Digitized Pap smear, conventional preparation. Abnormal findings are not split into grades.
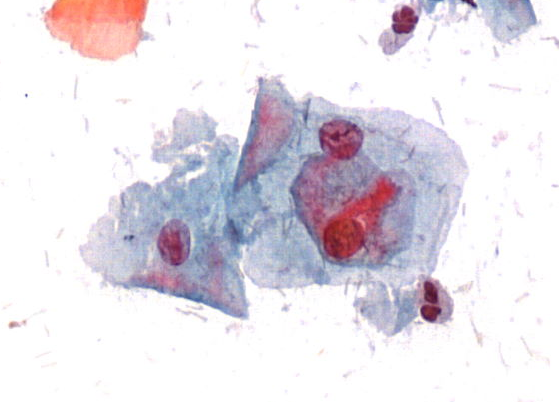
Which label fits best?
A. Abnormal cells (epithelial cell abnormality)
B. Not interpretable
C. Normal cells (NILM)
C. Normal cells (NILM)